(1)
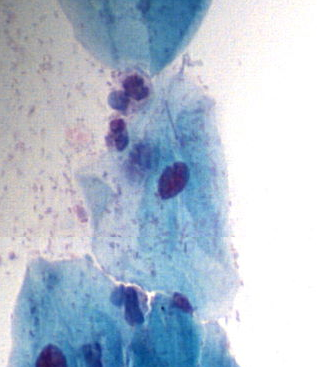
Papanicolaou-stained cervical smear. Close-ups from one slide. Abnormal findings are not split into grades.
Interpretation: normal cells (NILM).
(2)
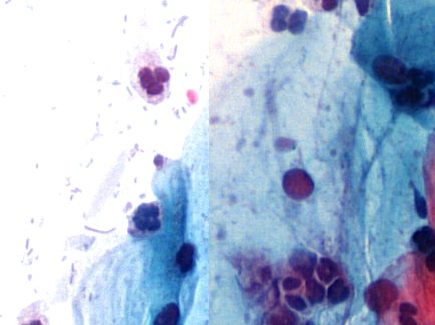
Interpretation: normal cells (NILM).
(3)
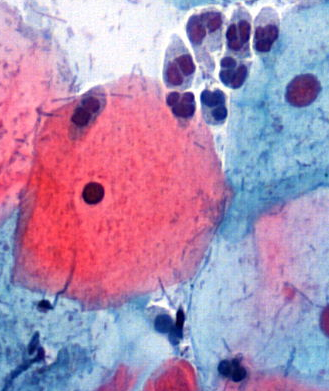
Normal cells (NILM).